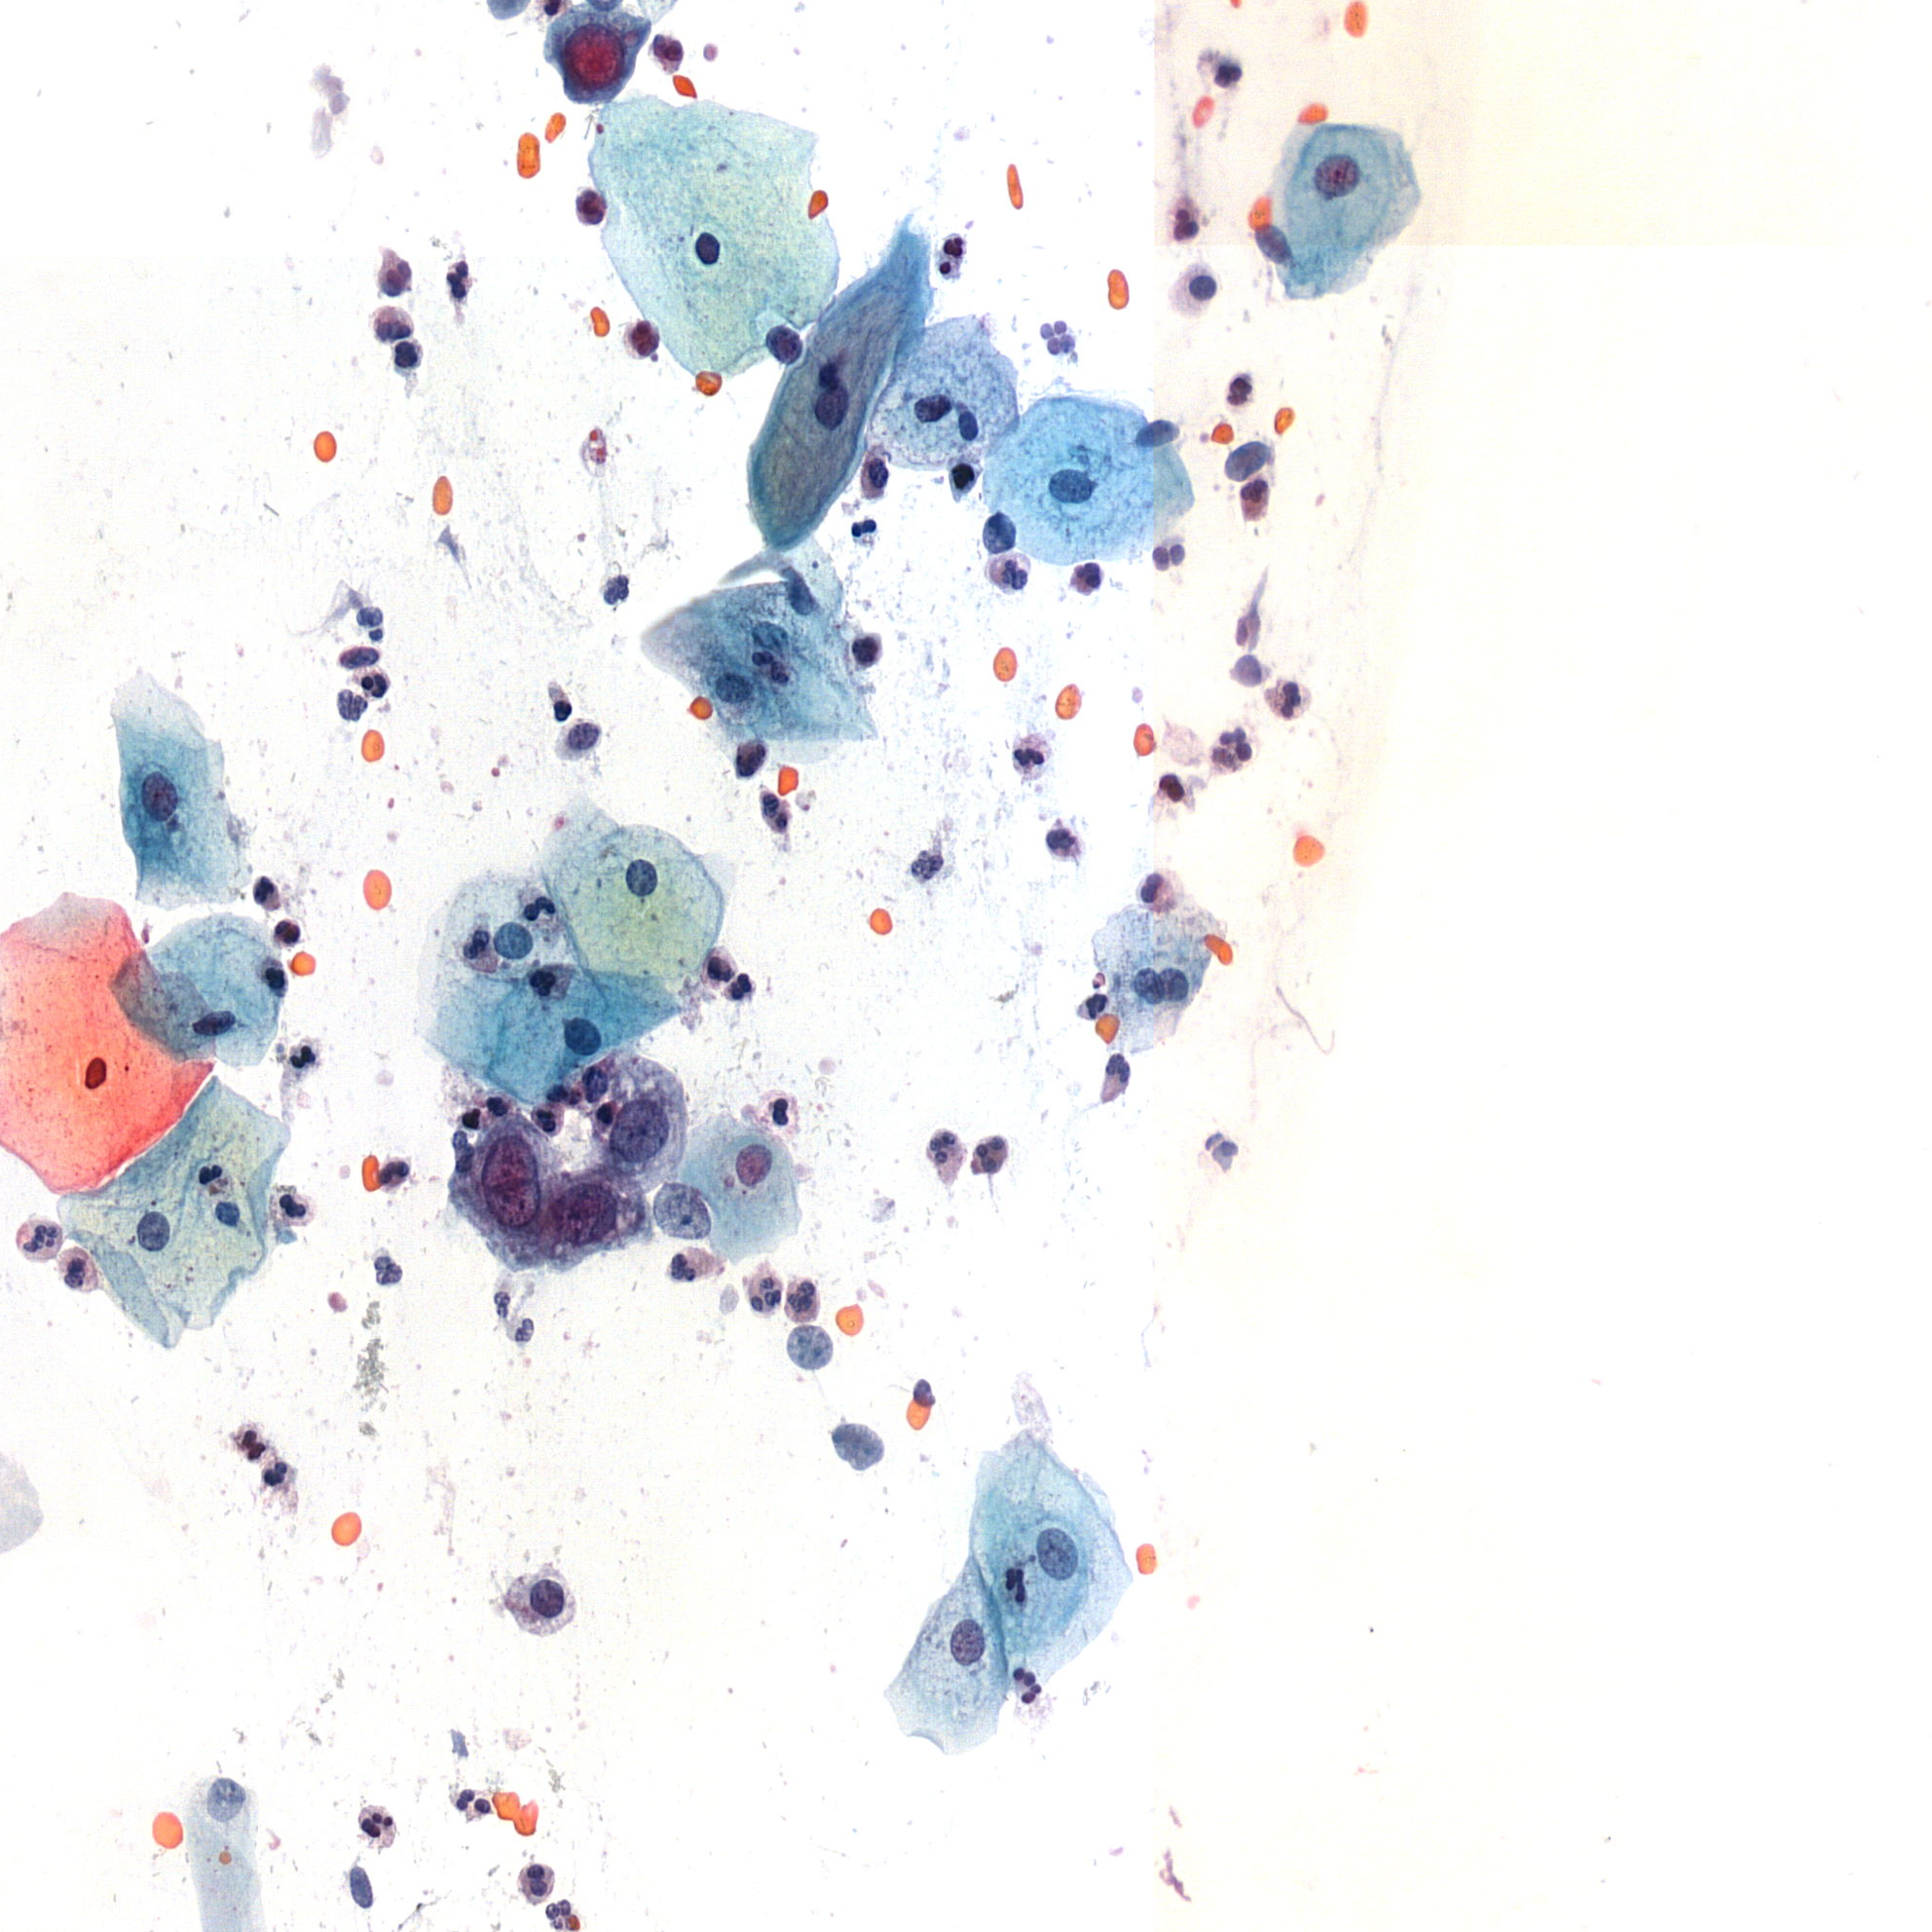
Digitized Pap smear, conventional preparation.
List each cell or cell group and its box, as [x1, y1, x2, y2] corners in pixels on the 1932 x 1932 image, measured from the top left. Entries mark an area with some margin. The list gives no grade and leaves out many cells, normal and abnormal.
Epithelial cell abnormality: [453, 0, 737, 164]
No epithelial abnormality (NILM): [575, 491, 960, 837]